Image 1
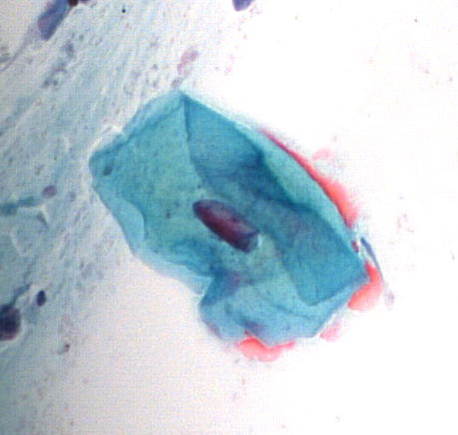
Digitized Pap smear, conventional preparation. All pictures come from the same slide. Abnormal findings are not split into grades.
Read as abnormal cells (epithelial cell abnormality).
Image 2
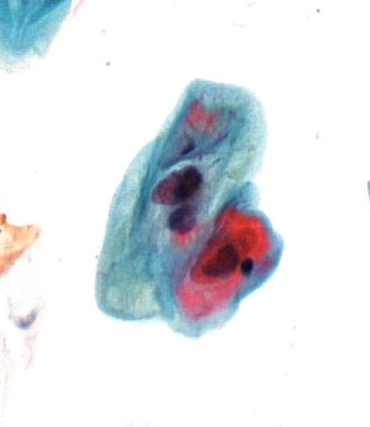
Classified as abnormal cells (epithelial cell abnormality).
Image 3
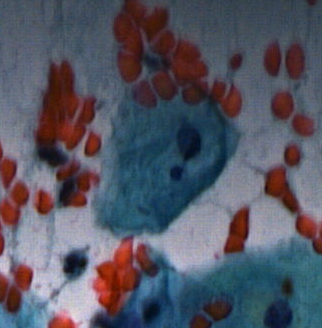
Seen here: negative for intraepithelial lesion or malignancy (NILM).
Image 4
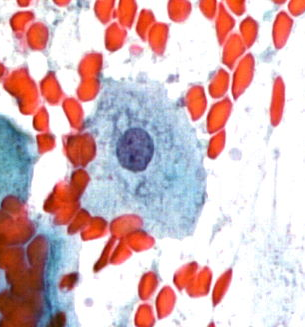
Interpretation: negative for intraepithelial lesion or malignancy (NILM).